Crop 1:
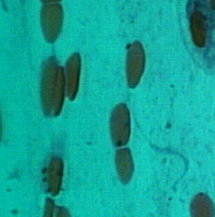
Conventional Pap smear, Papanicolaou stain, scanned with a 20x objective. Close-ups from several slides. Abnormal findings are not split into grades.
Classified as unsuitable for assessment.
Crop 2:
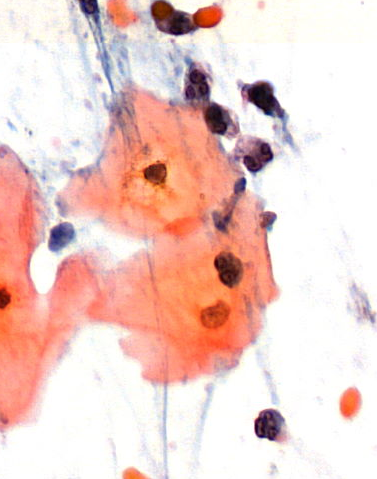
No epithelial abnormality (NILM).
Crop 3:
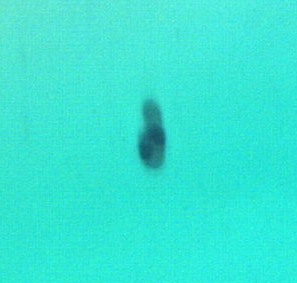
Seen here: unsuitable for assessment.